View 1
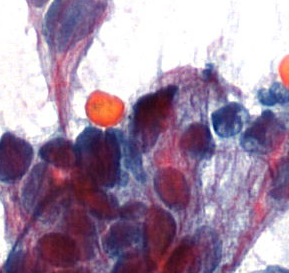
Cervical cytology (conventional smear), Papanicolaou stain.
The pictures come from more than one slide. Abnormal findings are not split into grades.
Read as abnormal cells (epithelial cell abnormality).
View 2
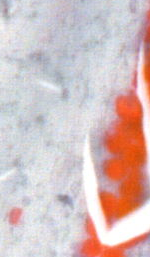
Classified as not interpretable.
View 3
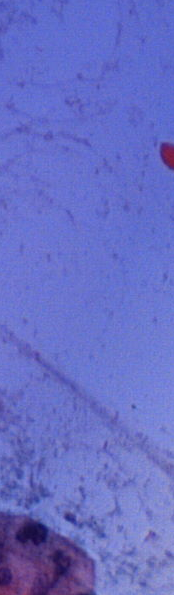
Read as not interpretable.
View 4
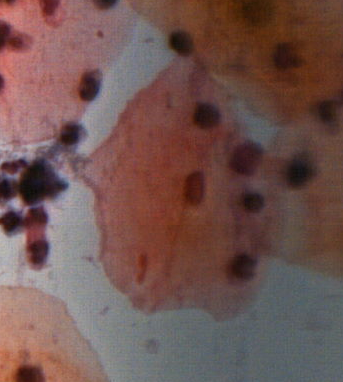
Interpretation: normal cells (NILM).
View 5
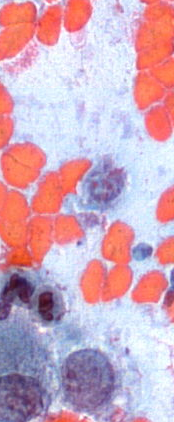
Abnormal cells (epithelial cell abnormality).